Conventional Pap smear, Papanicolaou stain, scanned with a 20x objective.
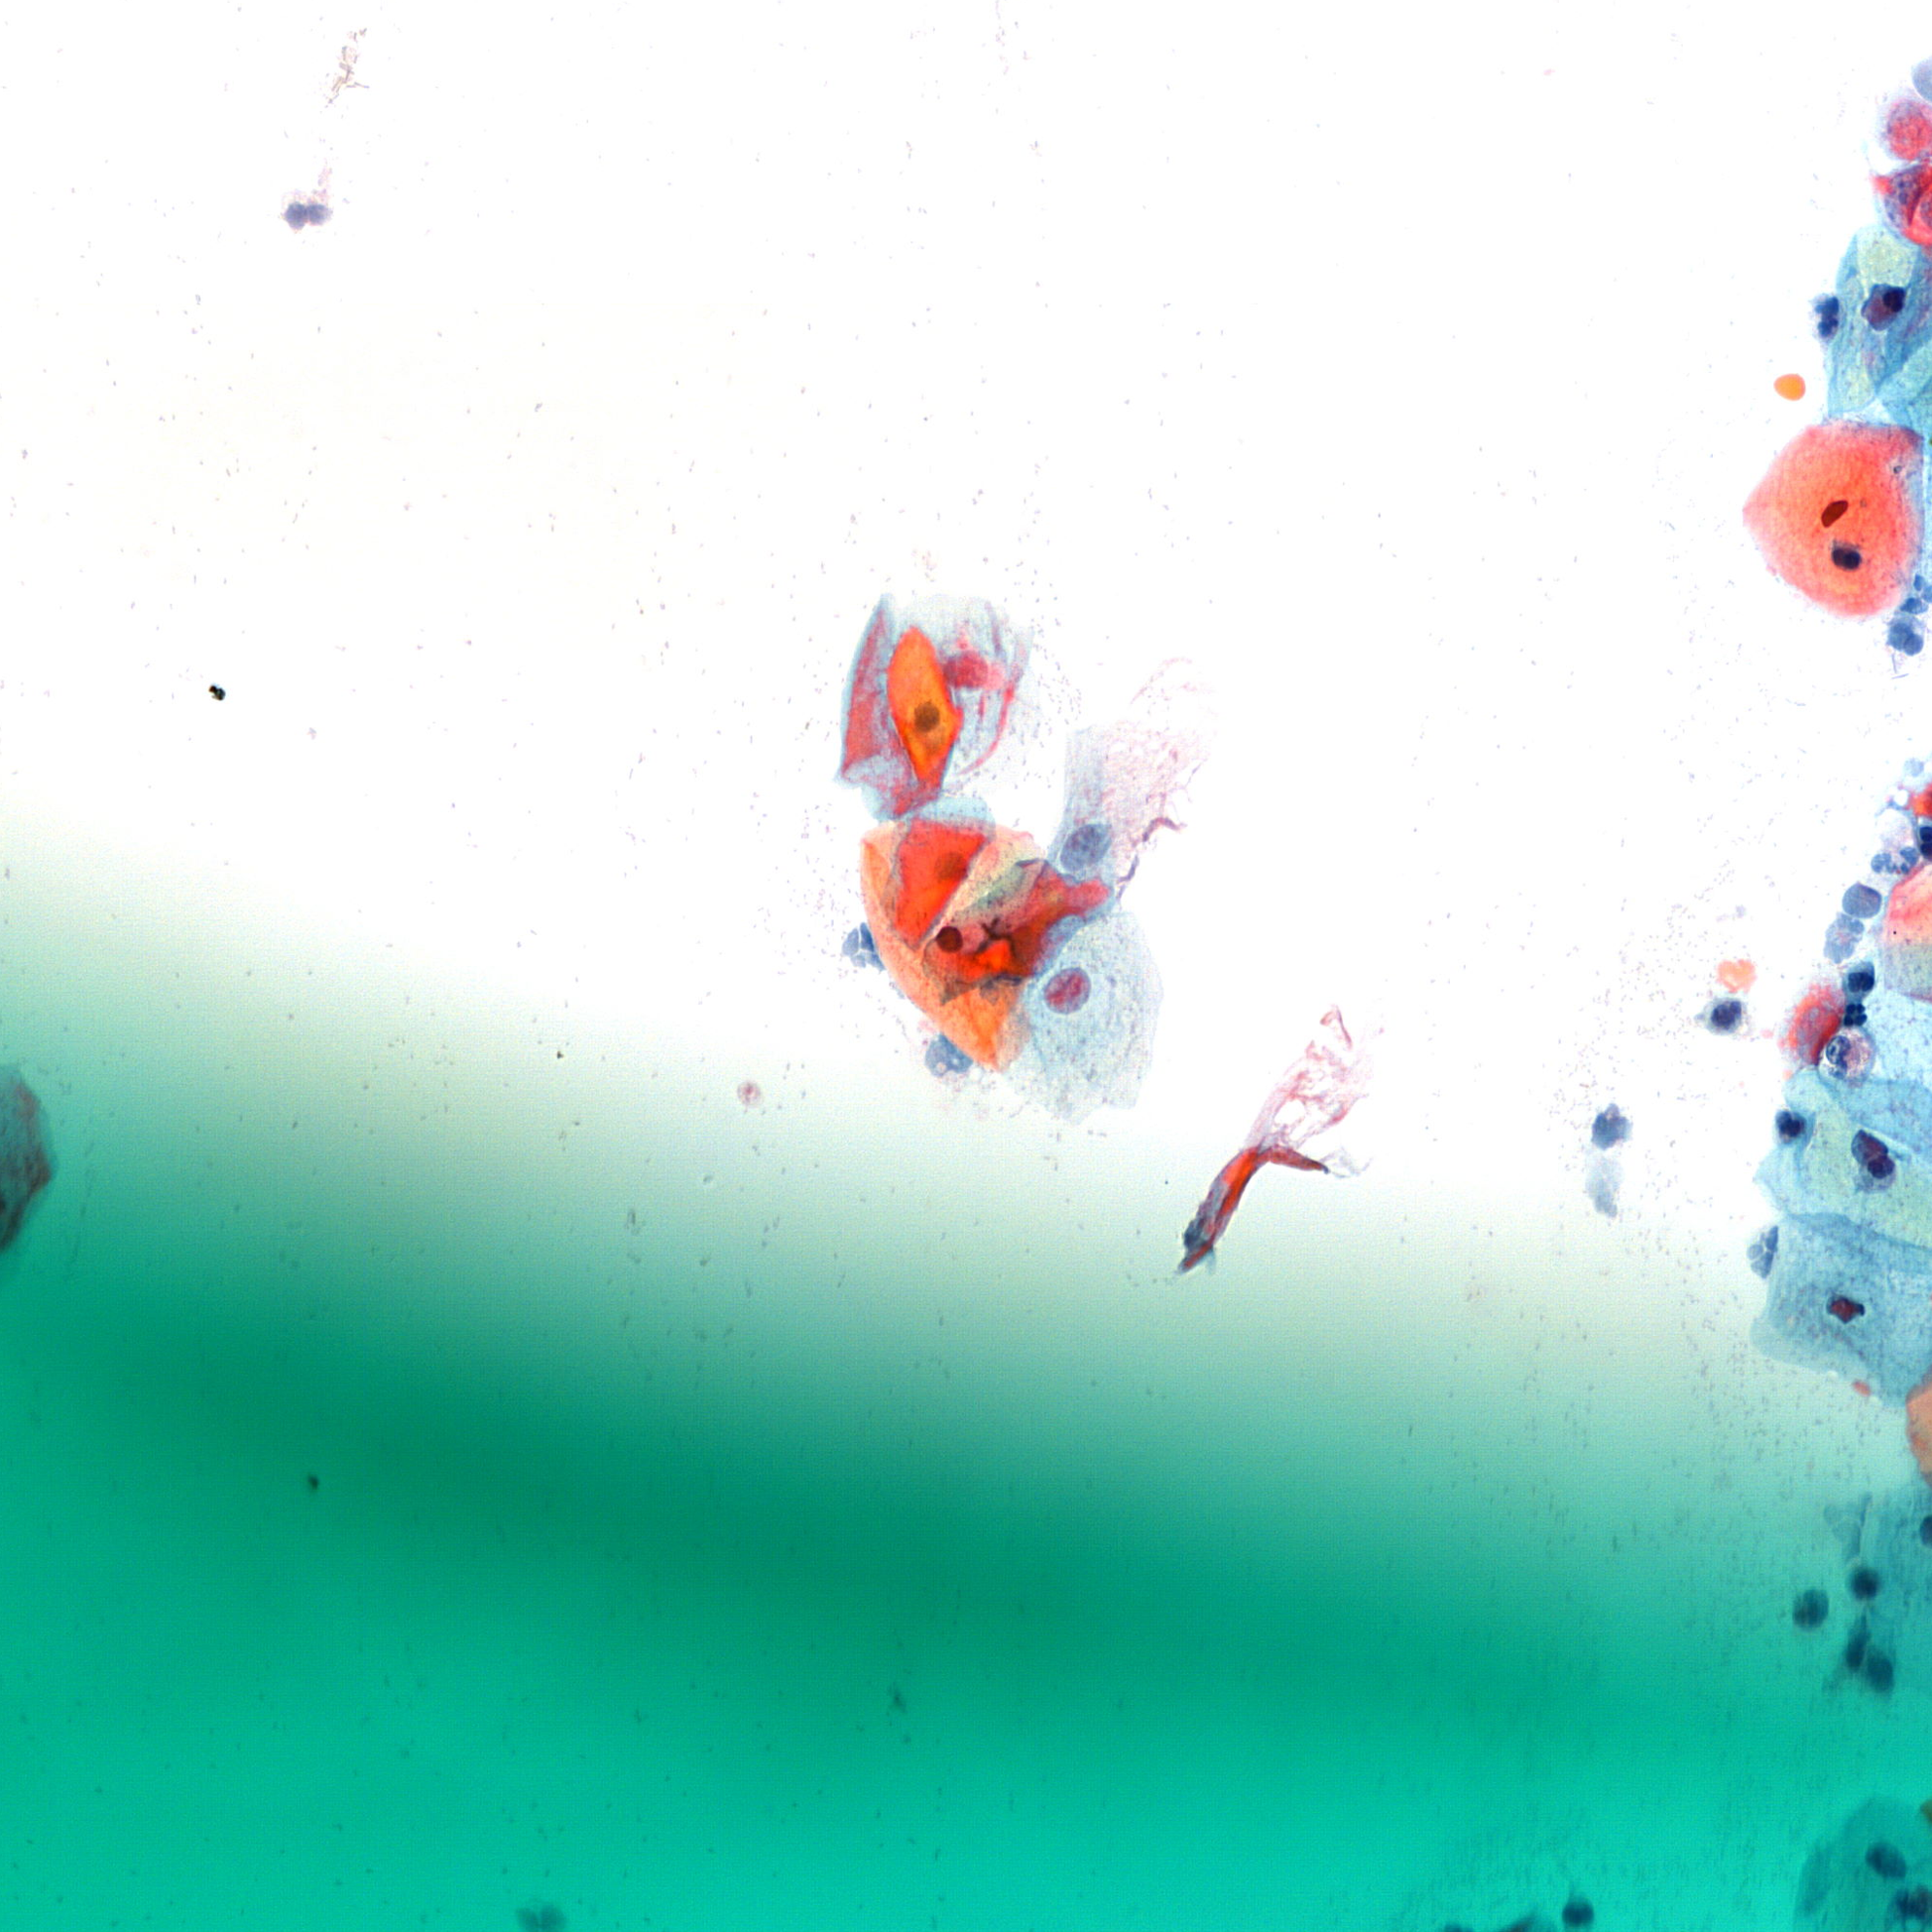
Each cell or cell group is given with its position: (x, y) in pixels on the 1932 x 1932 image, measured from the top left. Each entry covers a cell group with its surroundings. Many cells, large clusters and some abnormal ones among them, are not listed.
Negative for intraepithelial lesion or malignancy (NILM) at (1824, 538)
Negative for intraepithelial lesion or malignancy (NILM) at (912, 716)
Epithelial cell abnormality at (955, 944)
Negative for intraepithelial lesion or malignancy (NILM) at (1830, 1234)